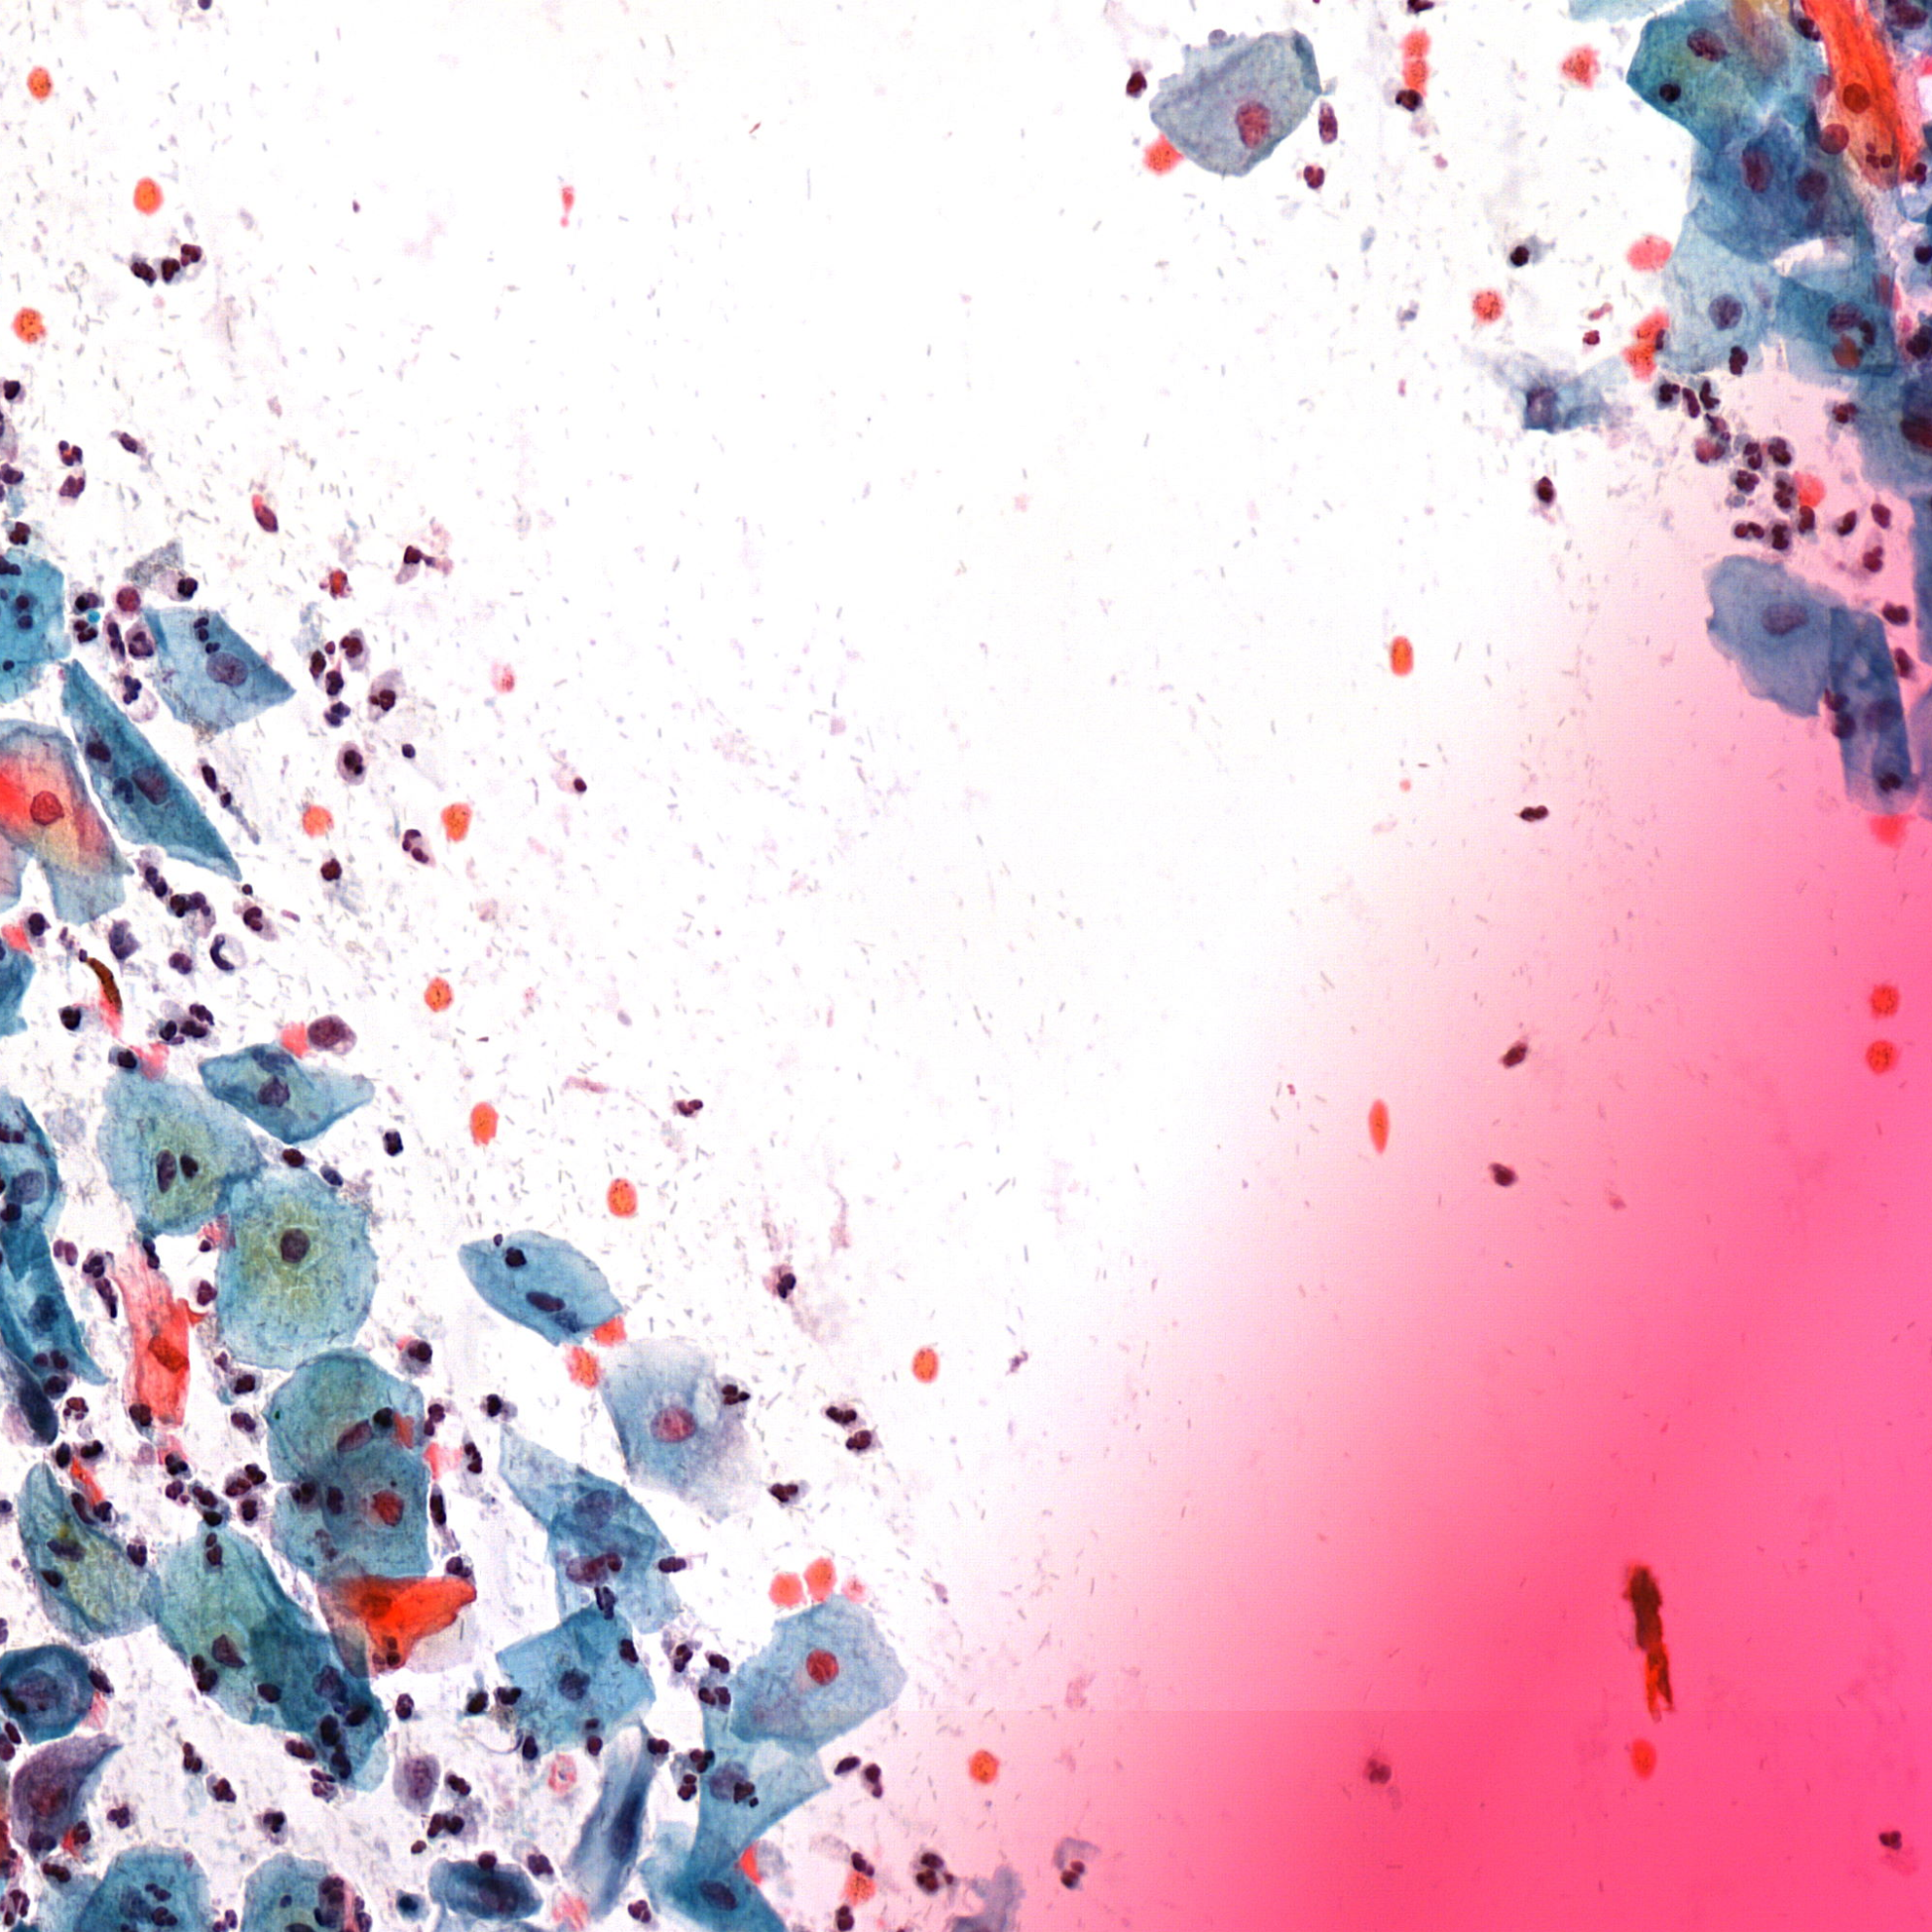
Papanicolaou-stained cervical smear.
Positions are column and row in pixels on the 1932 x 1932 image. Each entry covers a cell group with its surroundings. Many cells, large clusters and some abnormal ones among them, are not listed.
- column 1240, row 98: normal cells (NILM)
- column 31, row 623: normal cells (NILM)
- column 212, row 671: normal cells (NILM)
- column 32, row 1239: normal cells (NILM)
- column 541, row 1289: normal cells (NILM)
- column 674, row 1426: normal cells (NILM)
- column 47, row 1693: epithelial cell abnormality
- column 135, row 1895: not interpretable
- column 302, row 1901: not interpretable